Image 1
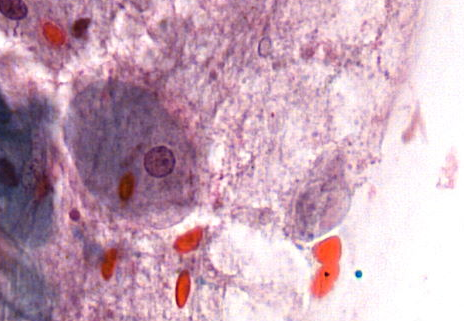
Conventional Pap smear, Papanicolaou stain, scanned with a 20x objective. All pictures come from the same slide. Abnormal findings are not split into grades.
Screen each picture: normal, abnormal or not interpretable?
Classified as normal cells (NILM).
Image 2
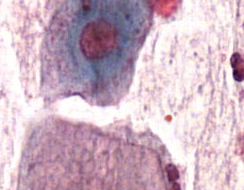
Interpretation: abnormal cells (epithelial cell abnormality).
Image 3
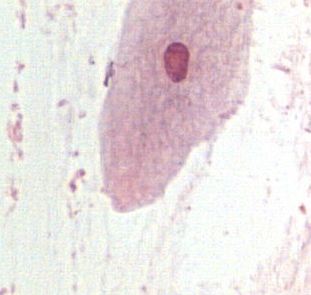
Classified as normal cells (NILM).
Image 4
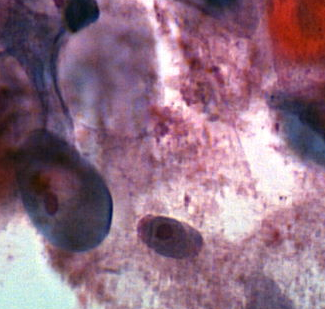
Read as normal cells (NILM).